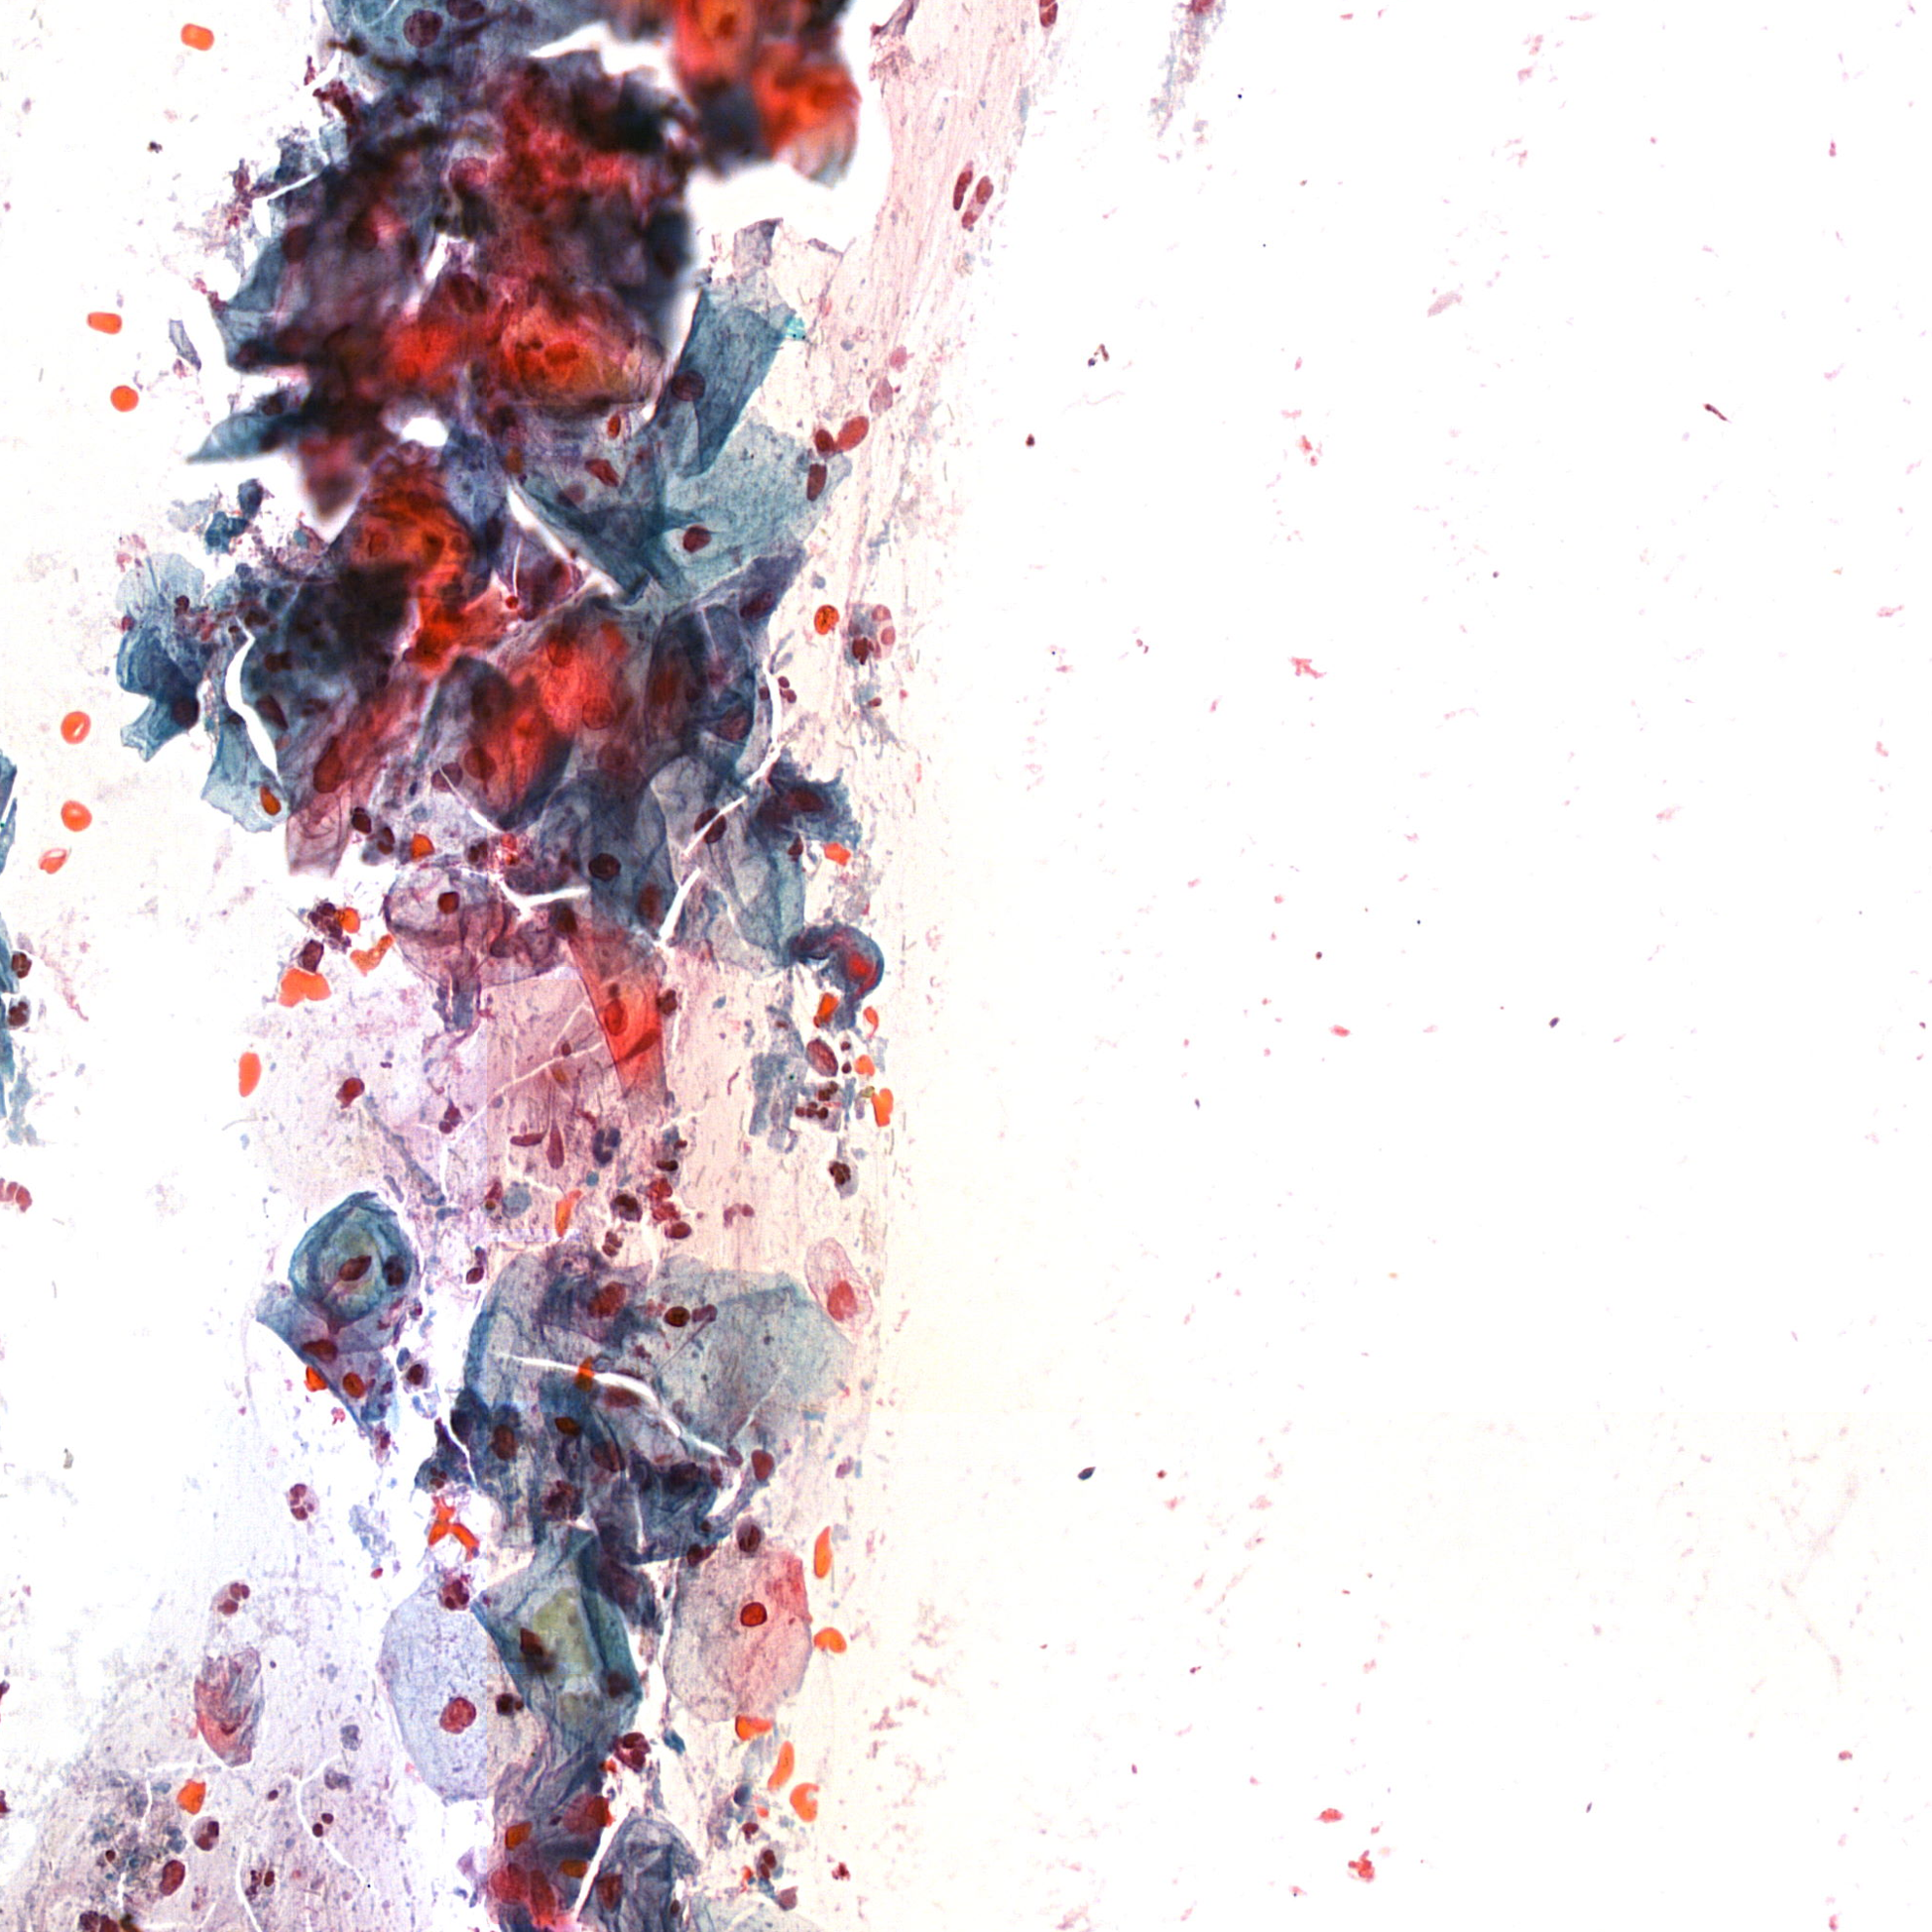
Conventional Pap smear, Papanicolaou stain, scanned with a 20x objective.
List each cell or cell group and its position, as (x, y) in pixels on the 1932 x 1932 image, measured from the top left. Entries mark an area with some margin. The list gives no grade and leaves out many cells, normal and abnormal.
- (341, 1294): normal cells (NILM)
- (555, 1299): abnormal cells (epithelial cell abnormality)
- (752, 1629): normal cells (NILM)
- (554, 1651): abnormal cells (epithelial cell abnormality)
- (420, 1681): abnormal cells (epithelial cell abnormality)